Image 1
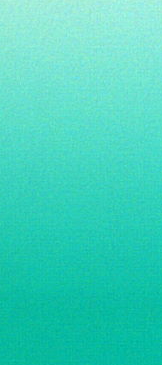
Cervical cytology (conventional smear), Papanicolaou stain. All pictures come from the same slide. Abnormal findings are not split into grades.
Not suitable for evaluation.
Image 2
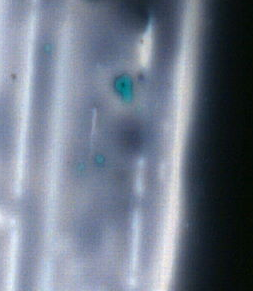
Not suitable for evaluation.
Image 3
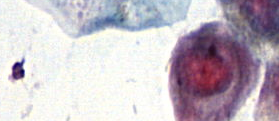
Read as abnormal epithelial cells.
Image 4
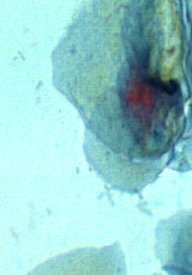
Read as not suitable for evaluation.